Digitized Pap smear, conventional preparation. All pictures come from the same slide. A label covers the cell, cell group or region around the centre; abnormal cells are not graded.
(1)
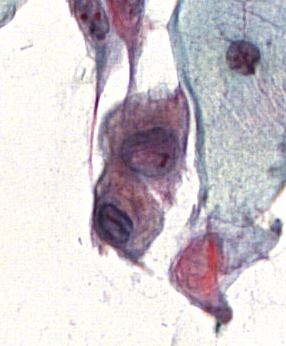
{"screening_result": "abnormal cells (epithelial cell abnormality)"}
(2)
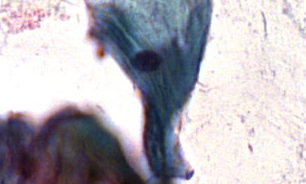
{"screening_result": "not interpretable"}
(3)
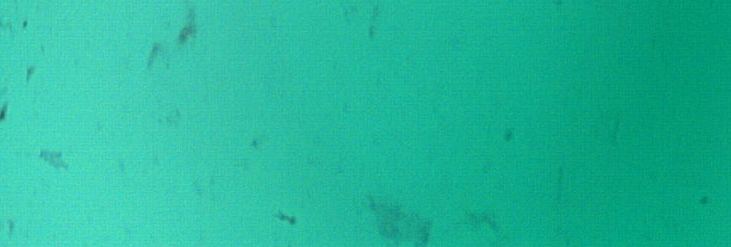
{"screening_result": "not interpretable"}